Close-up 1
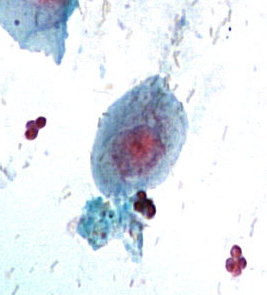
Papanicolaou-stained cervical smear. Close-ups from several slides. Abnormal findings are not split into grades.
{"screening_result": "abnormal cells (epithelial cell abnormality)"}
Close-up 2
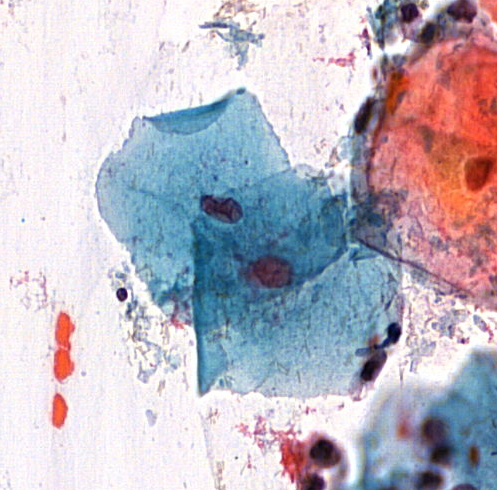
{"screening_result": "normal cells (NILM)"}
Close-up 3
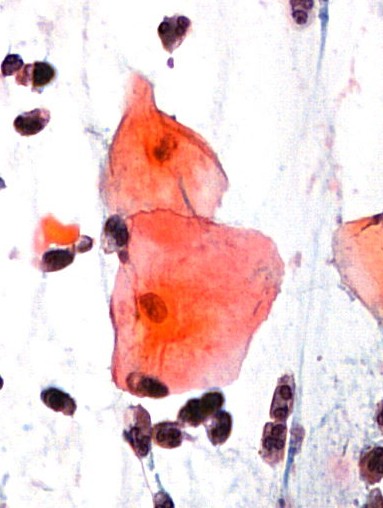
{"screening_result": "normal cells (NILM)"}
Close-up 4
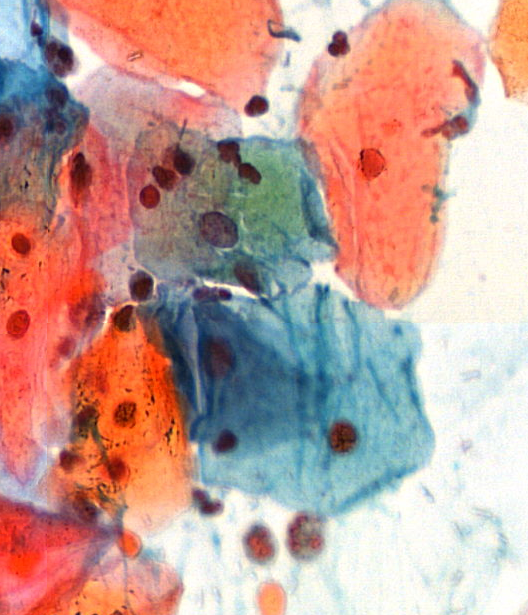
{"screening_result": "normal cells (NILM)"}